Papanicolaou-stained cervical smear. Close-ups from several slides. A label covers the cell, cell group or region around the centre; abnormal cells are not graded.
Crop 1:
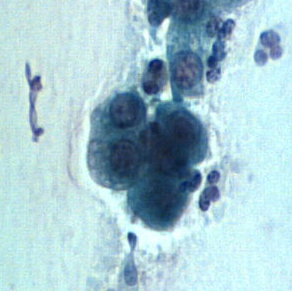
Classified as normal cells (NILM).
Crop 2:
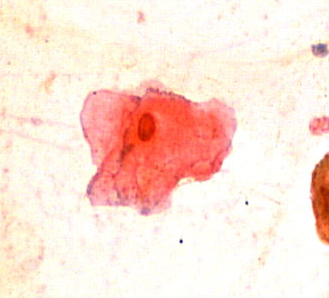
Read as normal cells (NILM).
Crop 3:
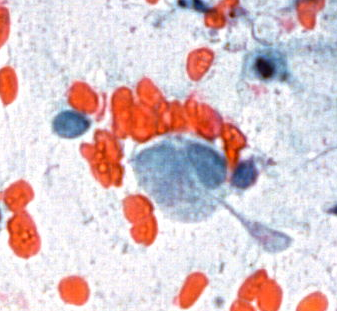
Classified as not interpretable.
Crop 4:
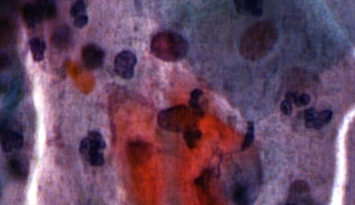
Read as normal cells (NILM).
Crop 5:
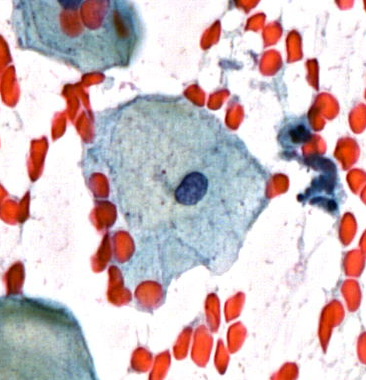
Seen here: normal cells (NILM).